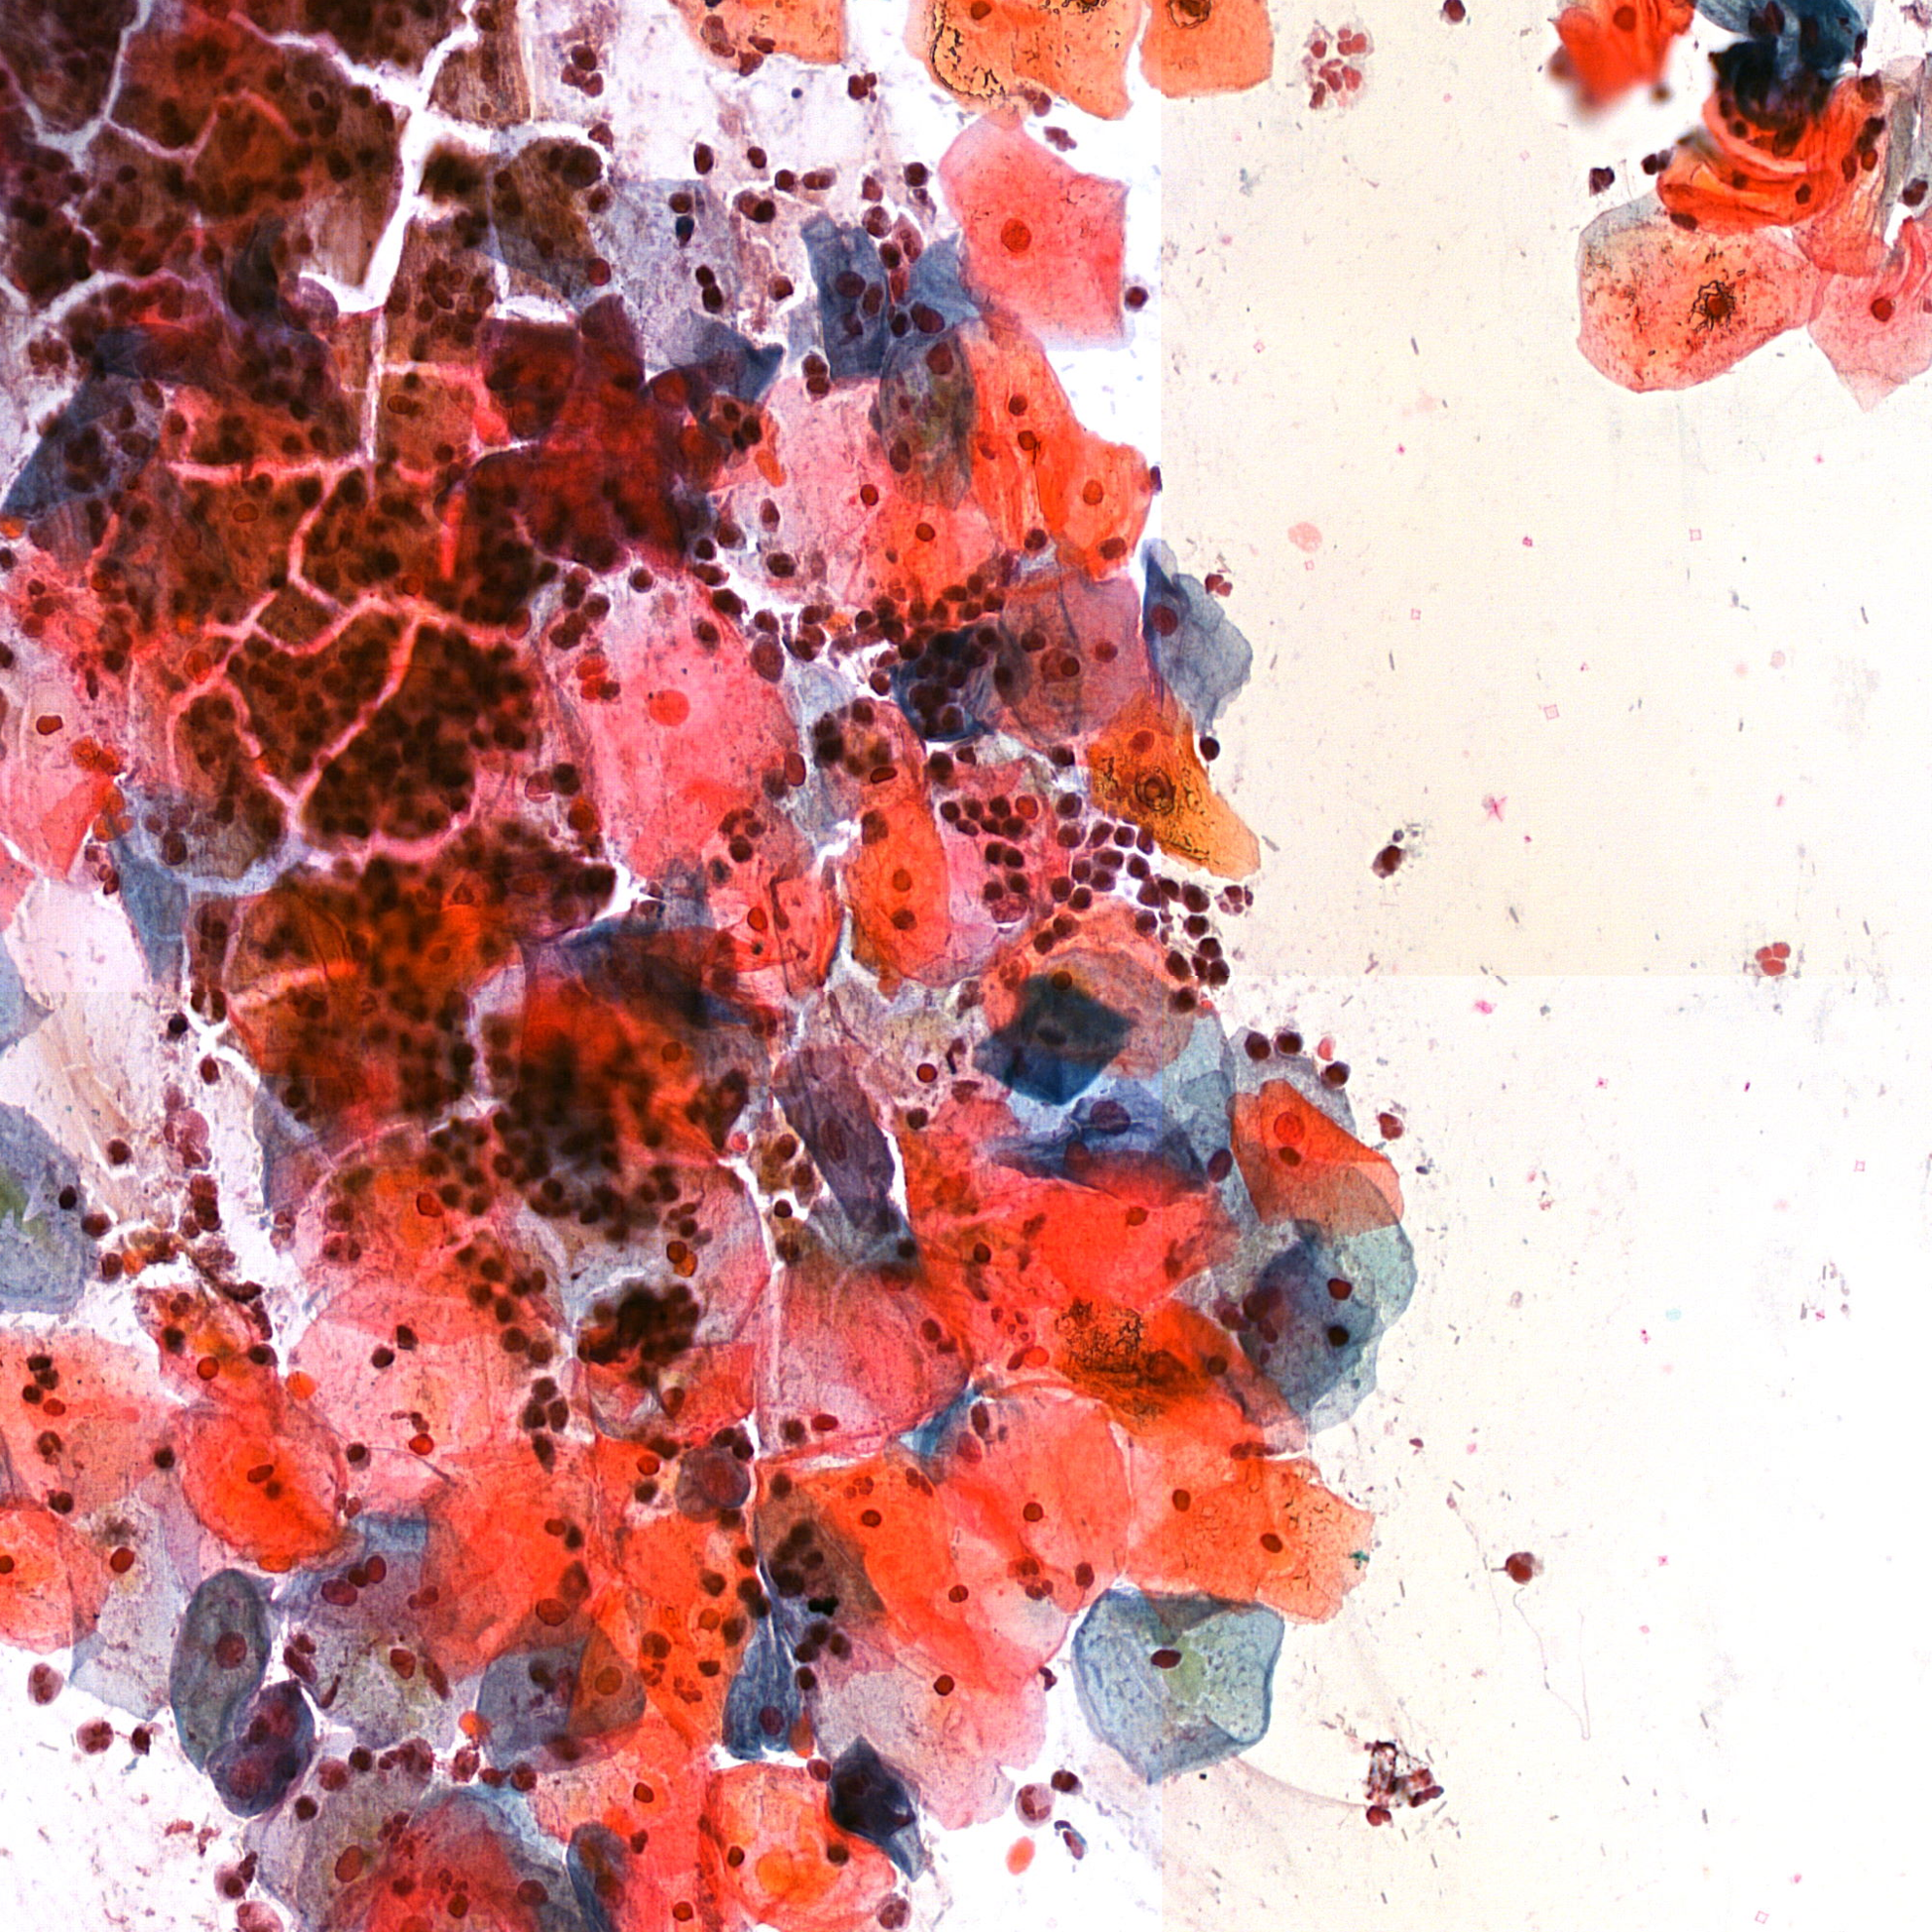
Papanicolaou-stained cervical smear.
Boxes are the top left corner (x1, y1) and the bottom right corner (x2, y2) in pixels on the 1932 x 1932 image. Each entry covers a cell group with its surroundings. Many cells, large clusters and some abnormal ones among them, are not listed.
Abnormal cells (epithelial cell abnormality): x1=79, y1=1470, x2=361, y2=1839
No epithelial abnormality (NILM): x1=1115, y1=1075, x2=1507, y2=1528; x1=916, y1=1619, x2=1121, y2=1842